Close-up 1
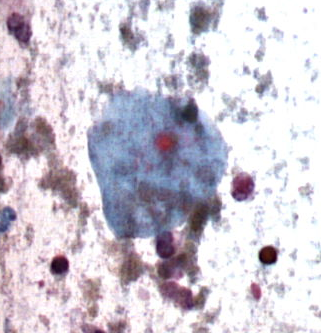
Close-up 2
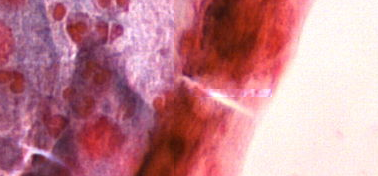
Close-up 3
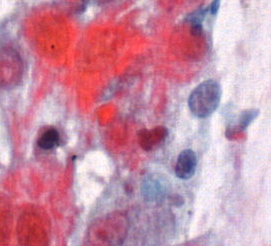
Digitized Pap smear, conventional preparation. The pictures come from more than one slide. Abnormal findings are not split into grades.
Close-up 1: no epithelial abnormality (NILM)
Close-up 2: not interpretable
Close-up 3: not interpretable